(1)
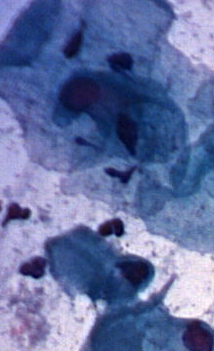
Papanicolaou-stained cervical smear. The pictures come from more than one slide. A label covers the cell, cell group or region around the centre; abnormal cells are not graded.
Interpretation: normal cells (NILM).
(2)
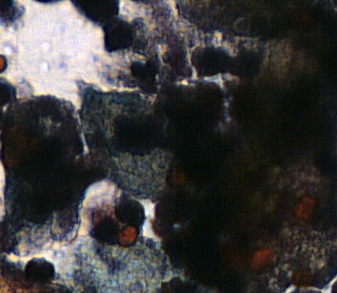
Not interpretable.
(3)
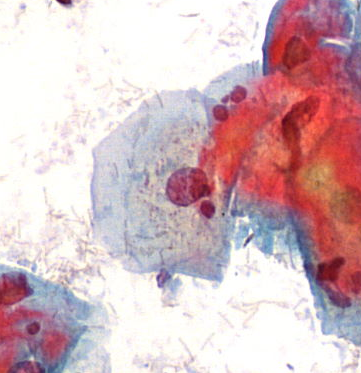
Read as normal cells (NILM).